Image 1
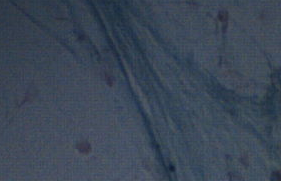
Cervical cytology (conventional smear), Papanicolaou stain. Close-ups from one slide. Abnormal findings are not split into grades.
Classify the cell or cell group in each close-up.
Read as unsuitable for assessment.
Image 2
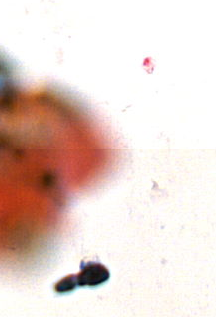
Seen here: unsuitable for assessment.
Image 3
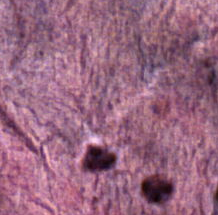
Read as unsuitable for assessment.
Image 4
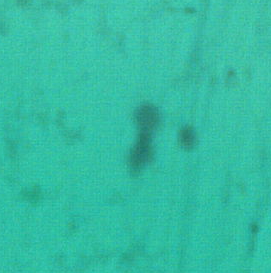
Interpretation: unsuitable for assessment.
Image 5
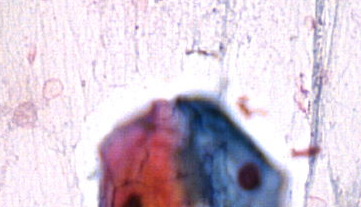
Read as unsuitable for assessment.